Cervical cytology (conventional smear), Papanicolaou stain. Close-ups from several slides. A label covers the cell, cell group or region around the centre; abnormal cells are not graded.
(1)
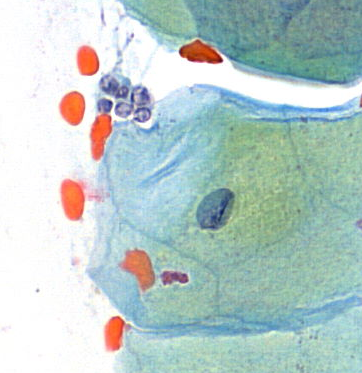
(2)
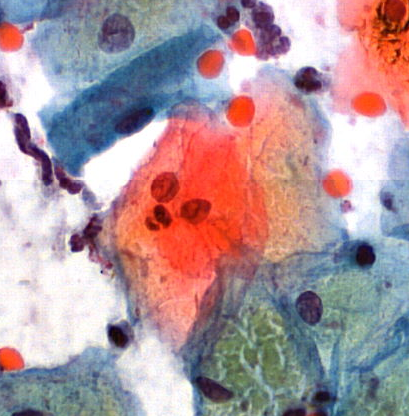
Image 1: negative for intraepithelial lesion or malignancy (NILM)
Image 2: negative for intraepithelial lesion or malignancy (NILM)